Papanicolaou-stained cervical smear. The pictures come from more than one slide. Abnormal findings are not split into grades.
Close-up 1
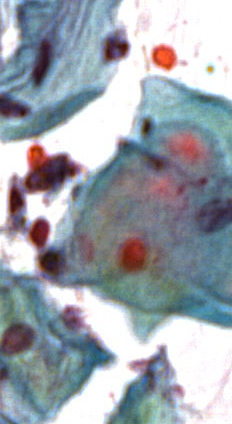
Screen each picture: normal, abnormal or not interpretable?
Read as negative for intraepithelial lesion or malignancy (NILM).
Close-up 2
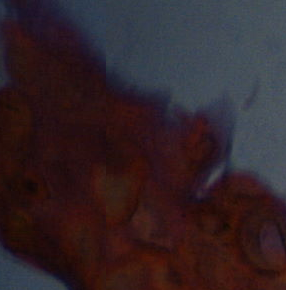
Not suitable for evaluation.
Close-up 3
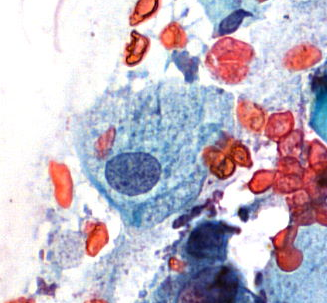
Seen here: not suitable for evaluation.
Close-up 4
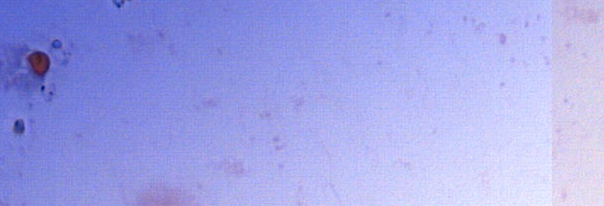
Not suitable for evaluation.
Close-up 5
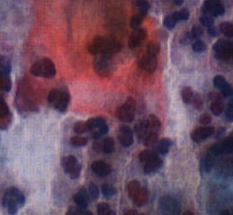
Classified as not suitable for evaluation.